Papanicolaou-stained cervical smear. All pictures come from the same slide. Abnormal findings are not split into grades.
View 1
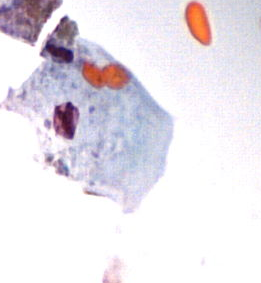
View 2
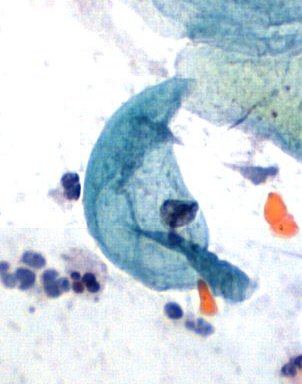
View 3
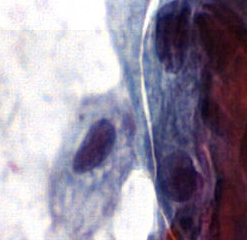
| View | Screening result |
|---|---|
| 1 | negative for intraepithelial lesion or malignancy (NILM) |
| 2 | negative for intraepithelial lesion or malignancy (NILM) |
| 3 | epithelial cell abnormality |